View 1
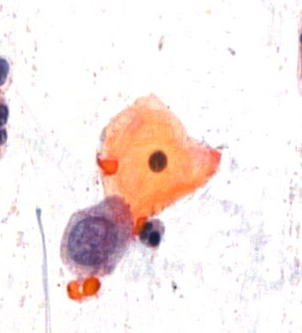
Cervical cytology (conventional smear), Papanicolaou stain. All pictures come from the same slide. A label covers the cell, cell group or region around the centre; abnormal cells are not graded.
Read as abnormal cells (epithelial cell abnormality).
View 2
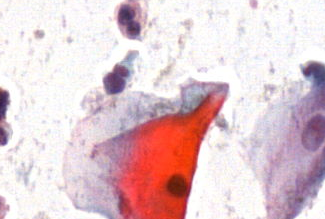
No epithelial abnormality (NILM).